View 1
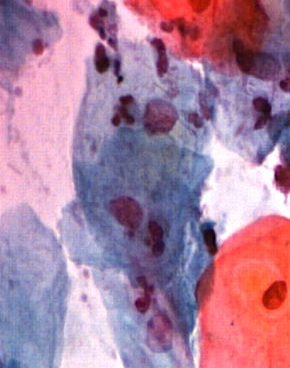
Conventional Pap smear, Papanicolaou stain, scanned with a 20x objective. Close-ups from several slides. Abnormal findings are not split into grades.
Screening result: no epithelial abnormality (NILM)
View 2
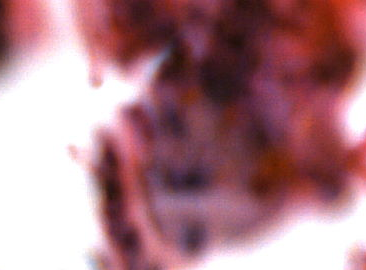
Screening result: not suitable for evaluation
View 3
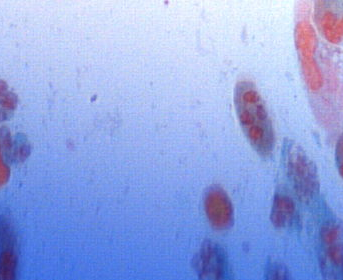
Screening result: not suitable for evaluation
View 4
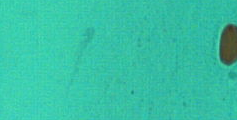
Screening result: not suitable for evaluation
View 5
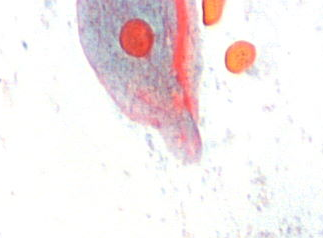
Screening result: not suitable for evaluation
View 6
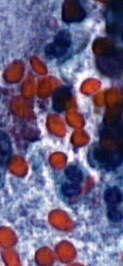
Screening result: not suitable for evaluation